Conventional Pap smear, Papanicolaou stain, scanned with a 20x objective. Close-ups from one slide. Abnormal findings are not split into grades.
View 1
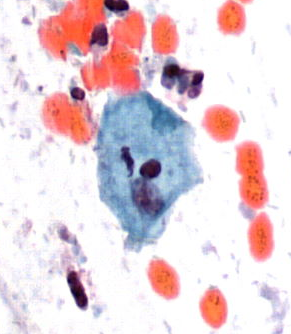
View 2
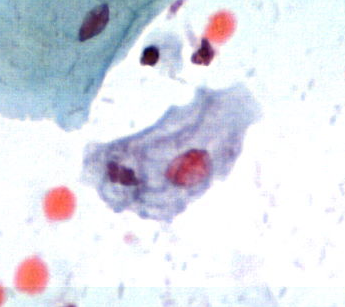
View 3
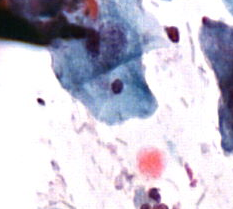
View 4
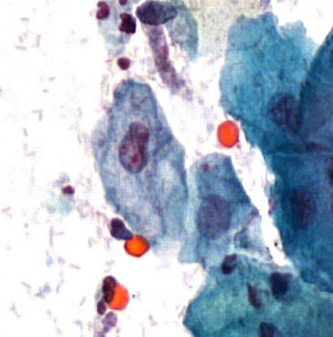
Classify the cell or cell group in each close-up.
View 1: no epithelial abnormality (NILM)
View 2: no epithelial abnormality (NILM)
View 3: no epithelial abnormality (NILM)
View 4: no epithelial abnormality (NILM)